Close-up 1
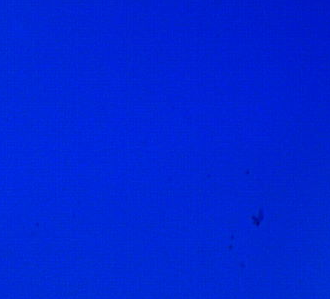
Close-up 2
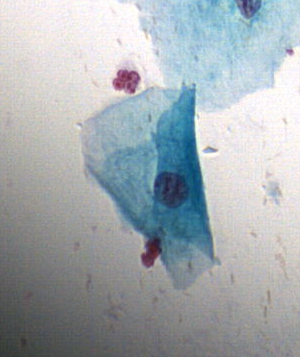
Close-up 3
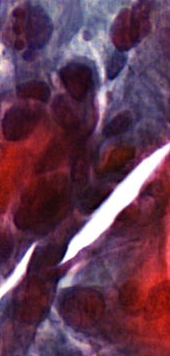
Conventional Pap smear, Papanicolaou stain, scanned with a 20x objective.
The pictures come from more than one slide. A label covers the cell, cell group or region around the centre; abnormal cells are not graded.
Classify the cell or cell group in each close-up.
Close-up 1: not interpretable
Close-up 2: normal, NILM
Close-up 3: epithelial cell abnormality